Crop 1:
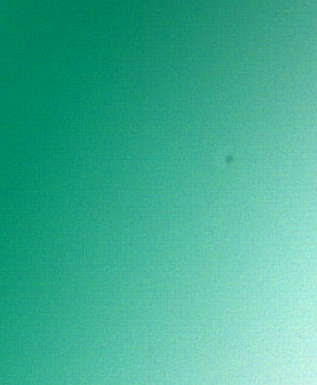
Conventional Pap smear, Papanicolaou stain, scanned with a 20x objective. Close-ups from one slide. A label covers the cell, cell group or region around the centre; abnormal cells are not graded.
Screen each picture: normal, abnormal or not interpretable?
Interpretation: not suitable for evaluation.
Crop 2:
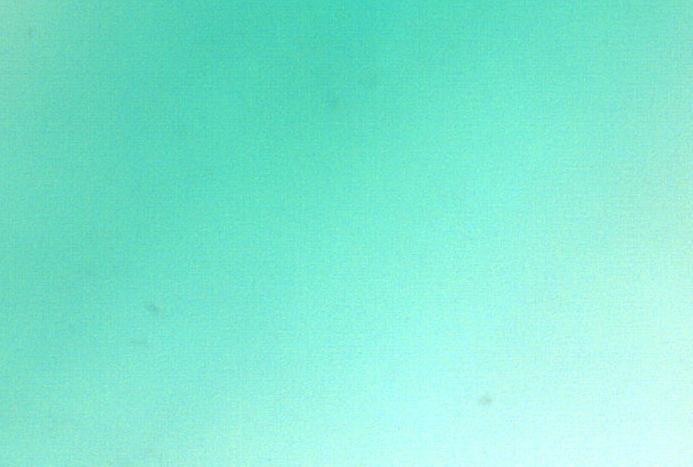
Interpretation: not suitable for evaluation.
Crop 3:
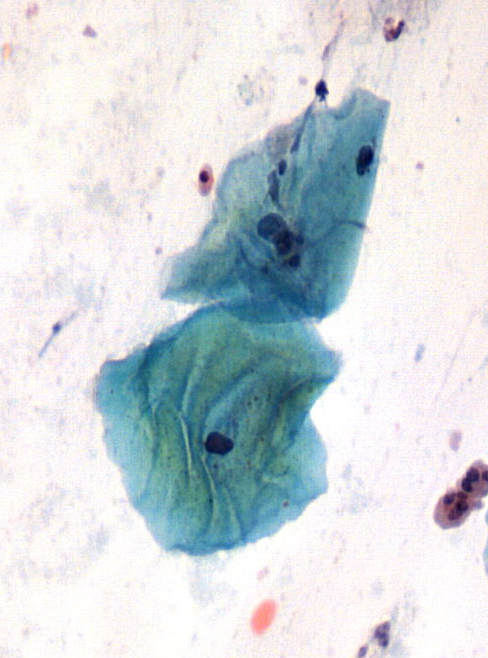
No epithelial abnormality (NILM).
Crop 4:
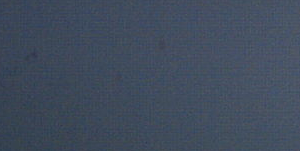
Not suitable for evaluation.
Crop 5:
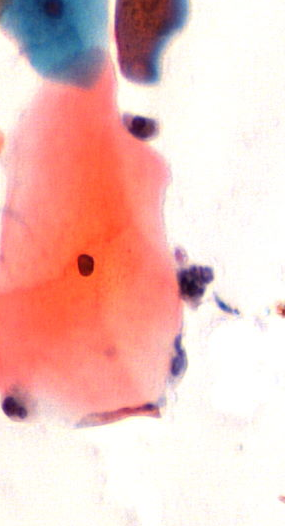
Interpretation: no epithelial abnormality (NILM).